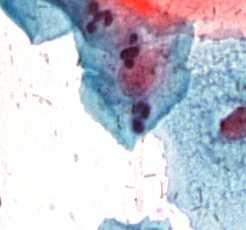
Digitized Pap smear, conventional preparation.
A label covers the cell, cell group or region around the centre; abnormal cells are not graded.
Seen here: normal, NILM.